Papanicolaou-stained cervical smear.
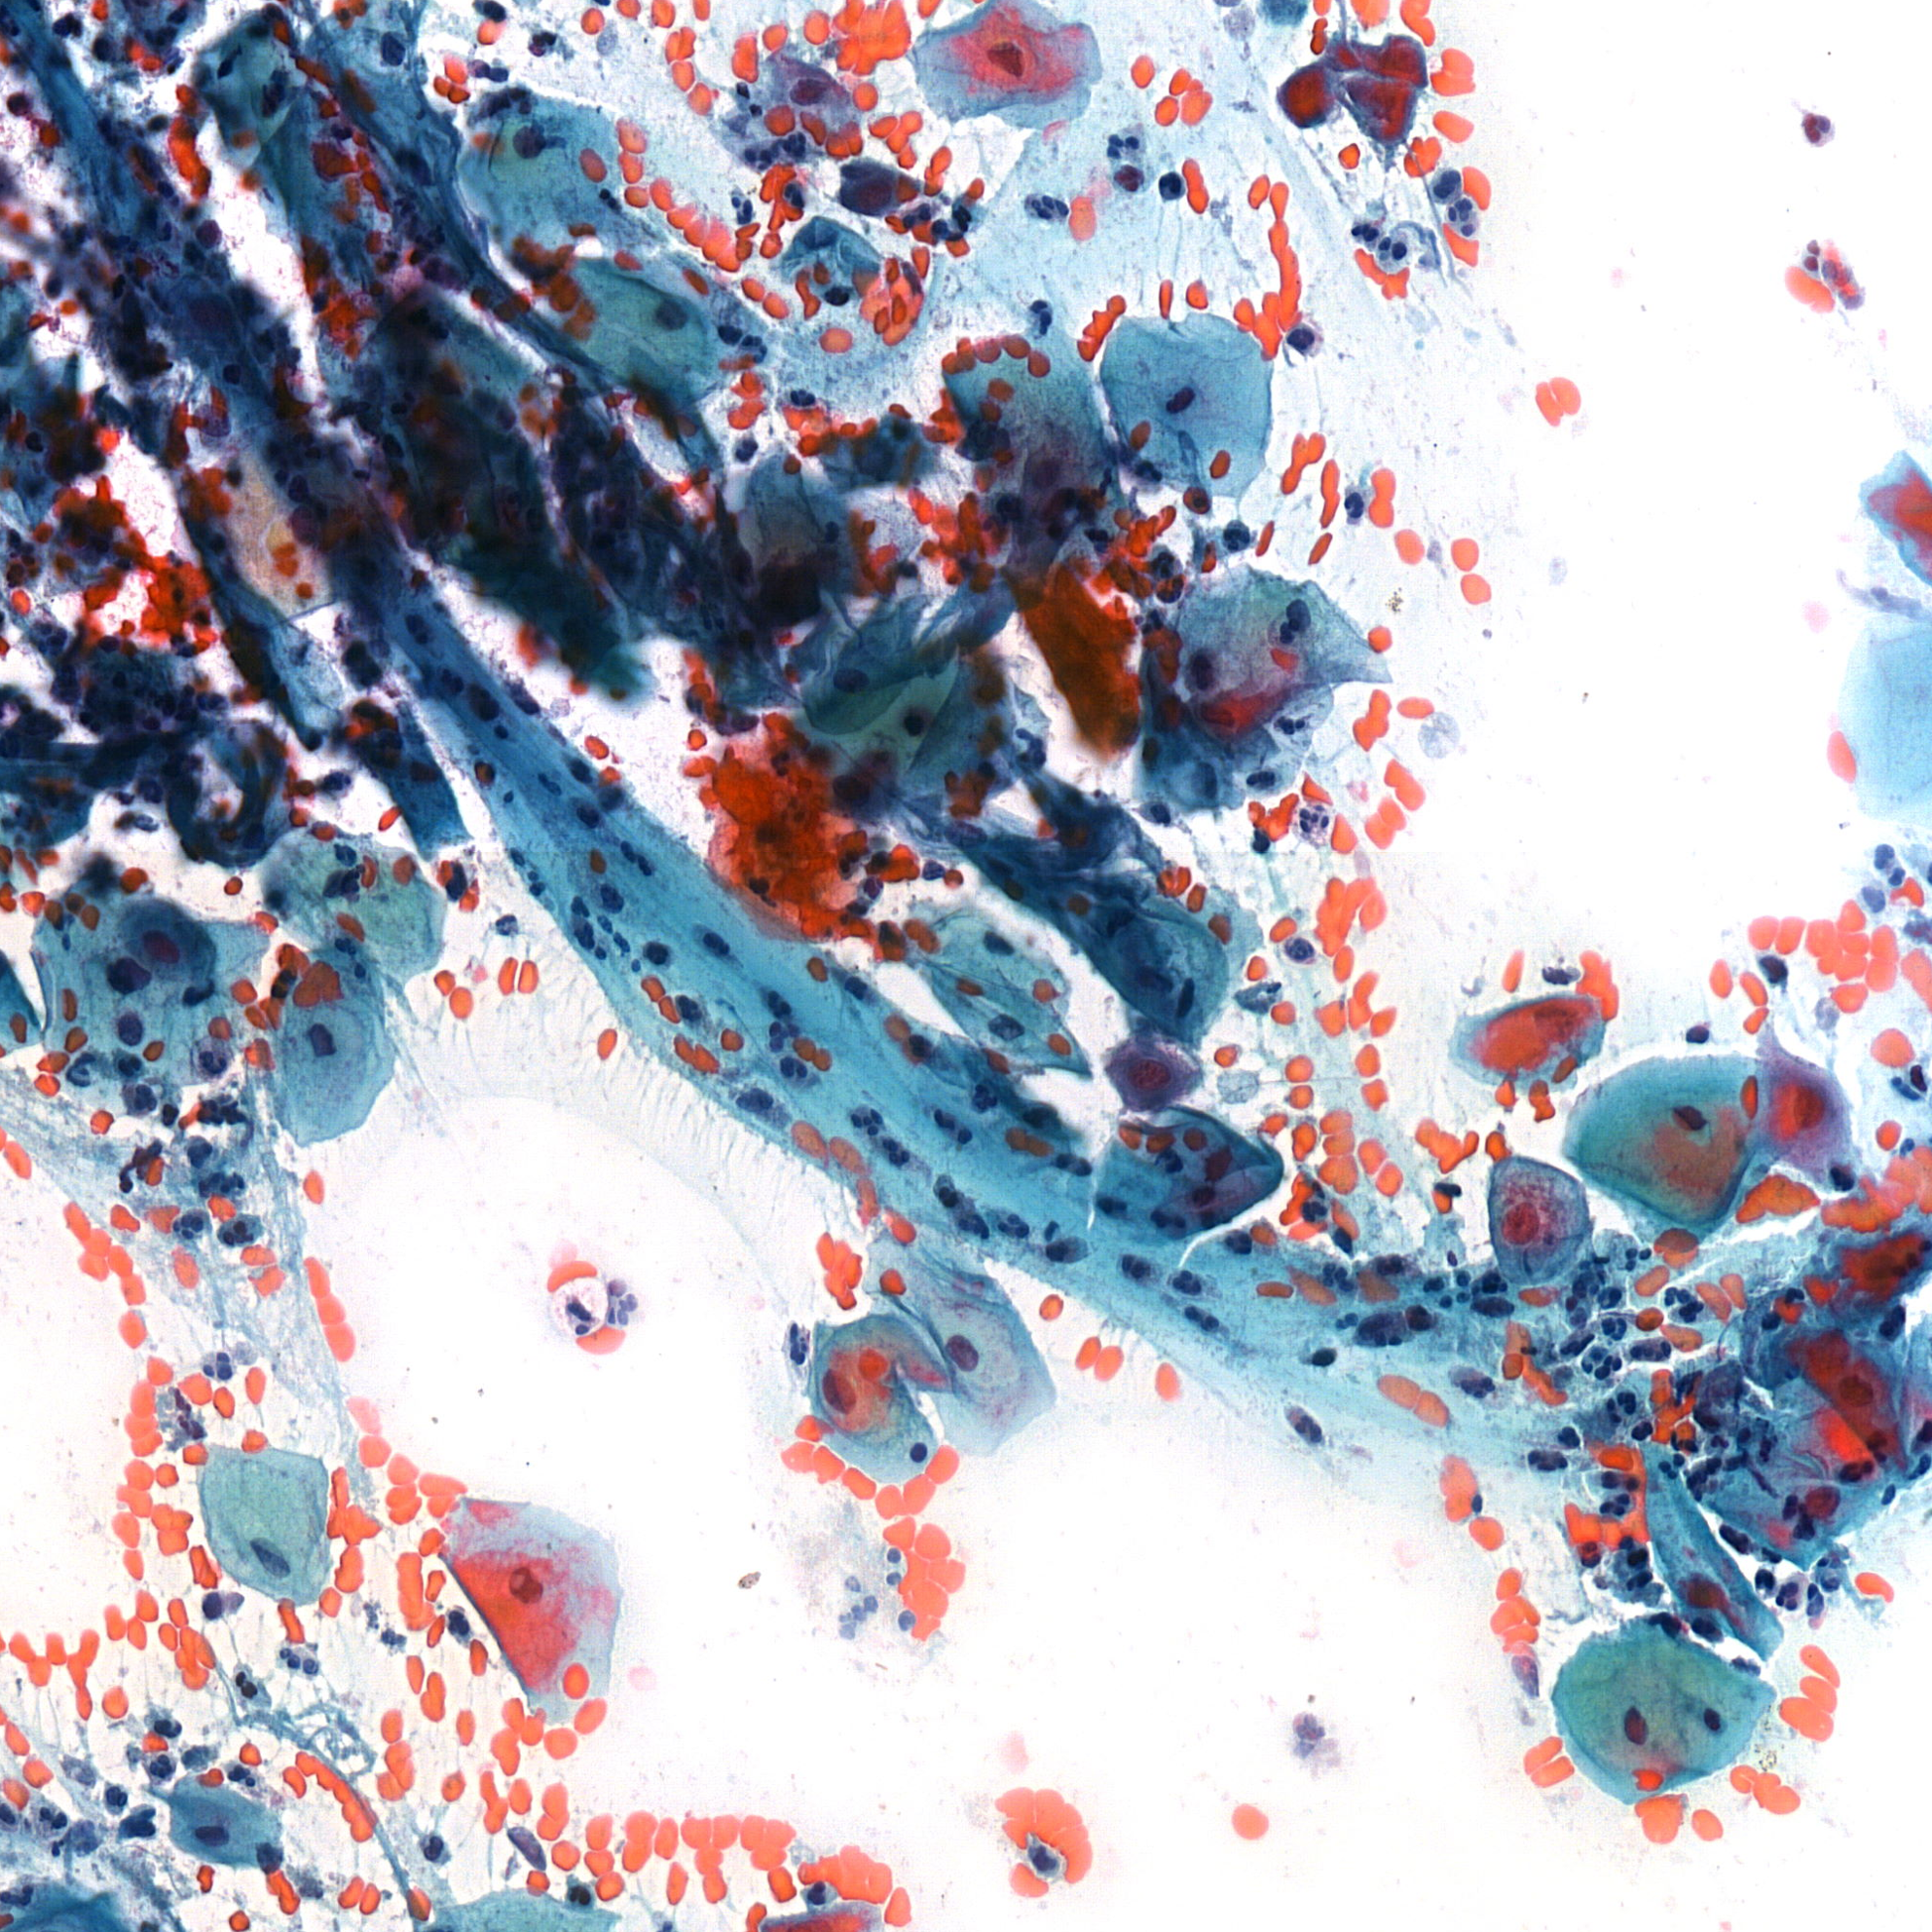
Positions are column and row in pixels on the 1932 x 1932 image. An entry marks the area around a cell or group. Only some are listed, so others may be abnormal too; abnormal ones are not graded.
Normal cells (NILM) at column 879, row 29
Normal cells (NILM) at column 657, row 321
Normal cells (NILM) at column 779, row 816
Normal cells (NILM) at column 1655, row 1147
Normal cells (NILM) at column 1524, row 1189
Normal cells (NILM) at column 1758, row 1486
Normal cells (NILM) at column 268, row 1525
Normal cells (NILM) at column 531, row 1605
Normal cells (NILM) at column 1661, row 1718
Normal cells (NILM) at column 228, row 1847